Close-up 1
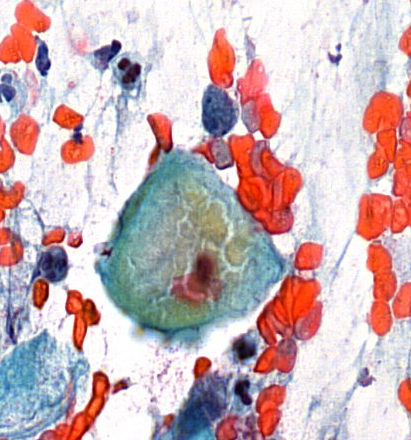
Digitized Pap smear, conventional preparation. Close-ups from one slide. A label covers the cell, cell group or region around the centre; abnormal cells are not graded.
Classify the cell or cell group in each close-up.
Interpretation: not interpretable.
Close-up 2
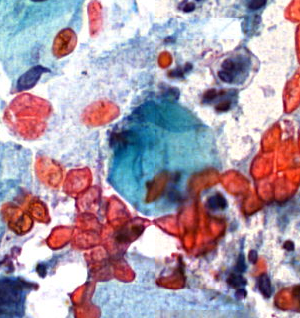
Read as no epithelial abnormality (NILM).
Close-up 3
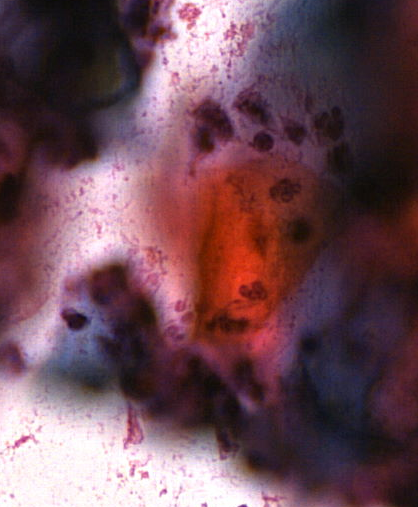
Seen here: not interpretable.
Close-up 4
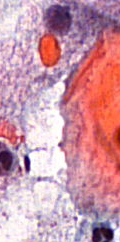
Interpretation: not interpretable.
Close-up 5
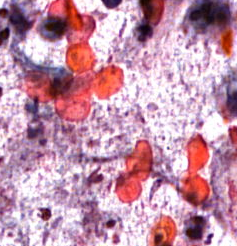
Classified as not interpretable.
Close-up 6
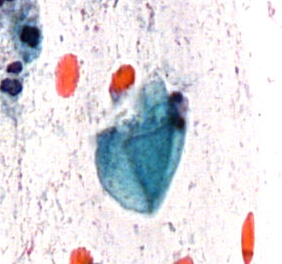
Classified as not interpretable.
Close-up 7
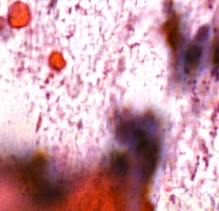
Seen here: not interpretable.
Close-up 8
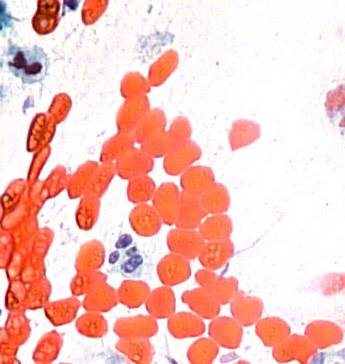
Read as not interpretable.